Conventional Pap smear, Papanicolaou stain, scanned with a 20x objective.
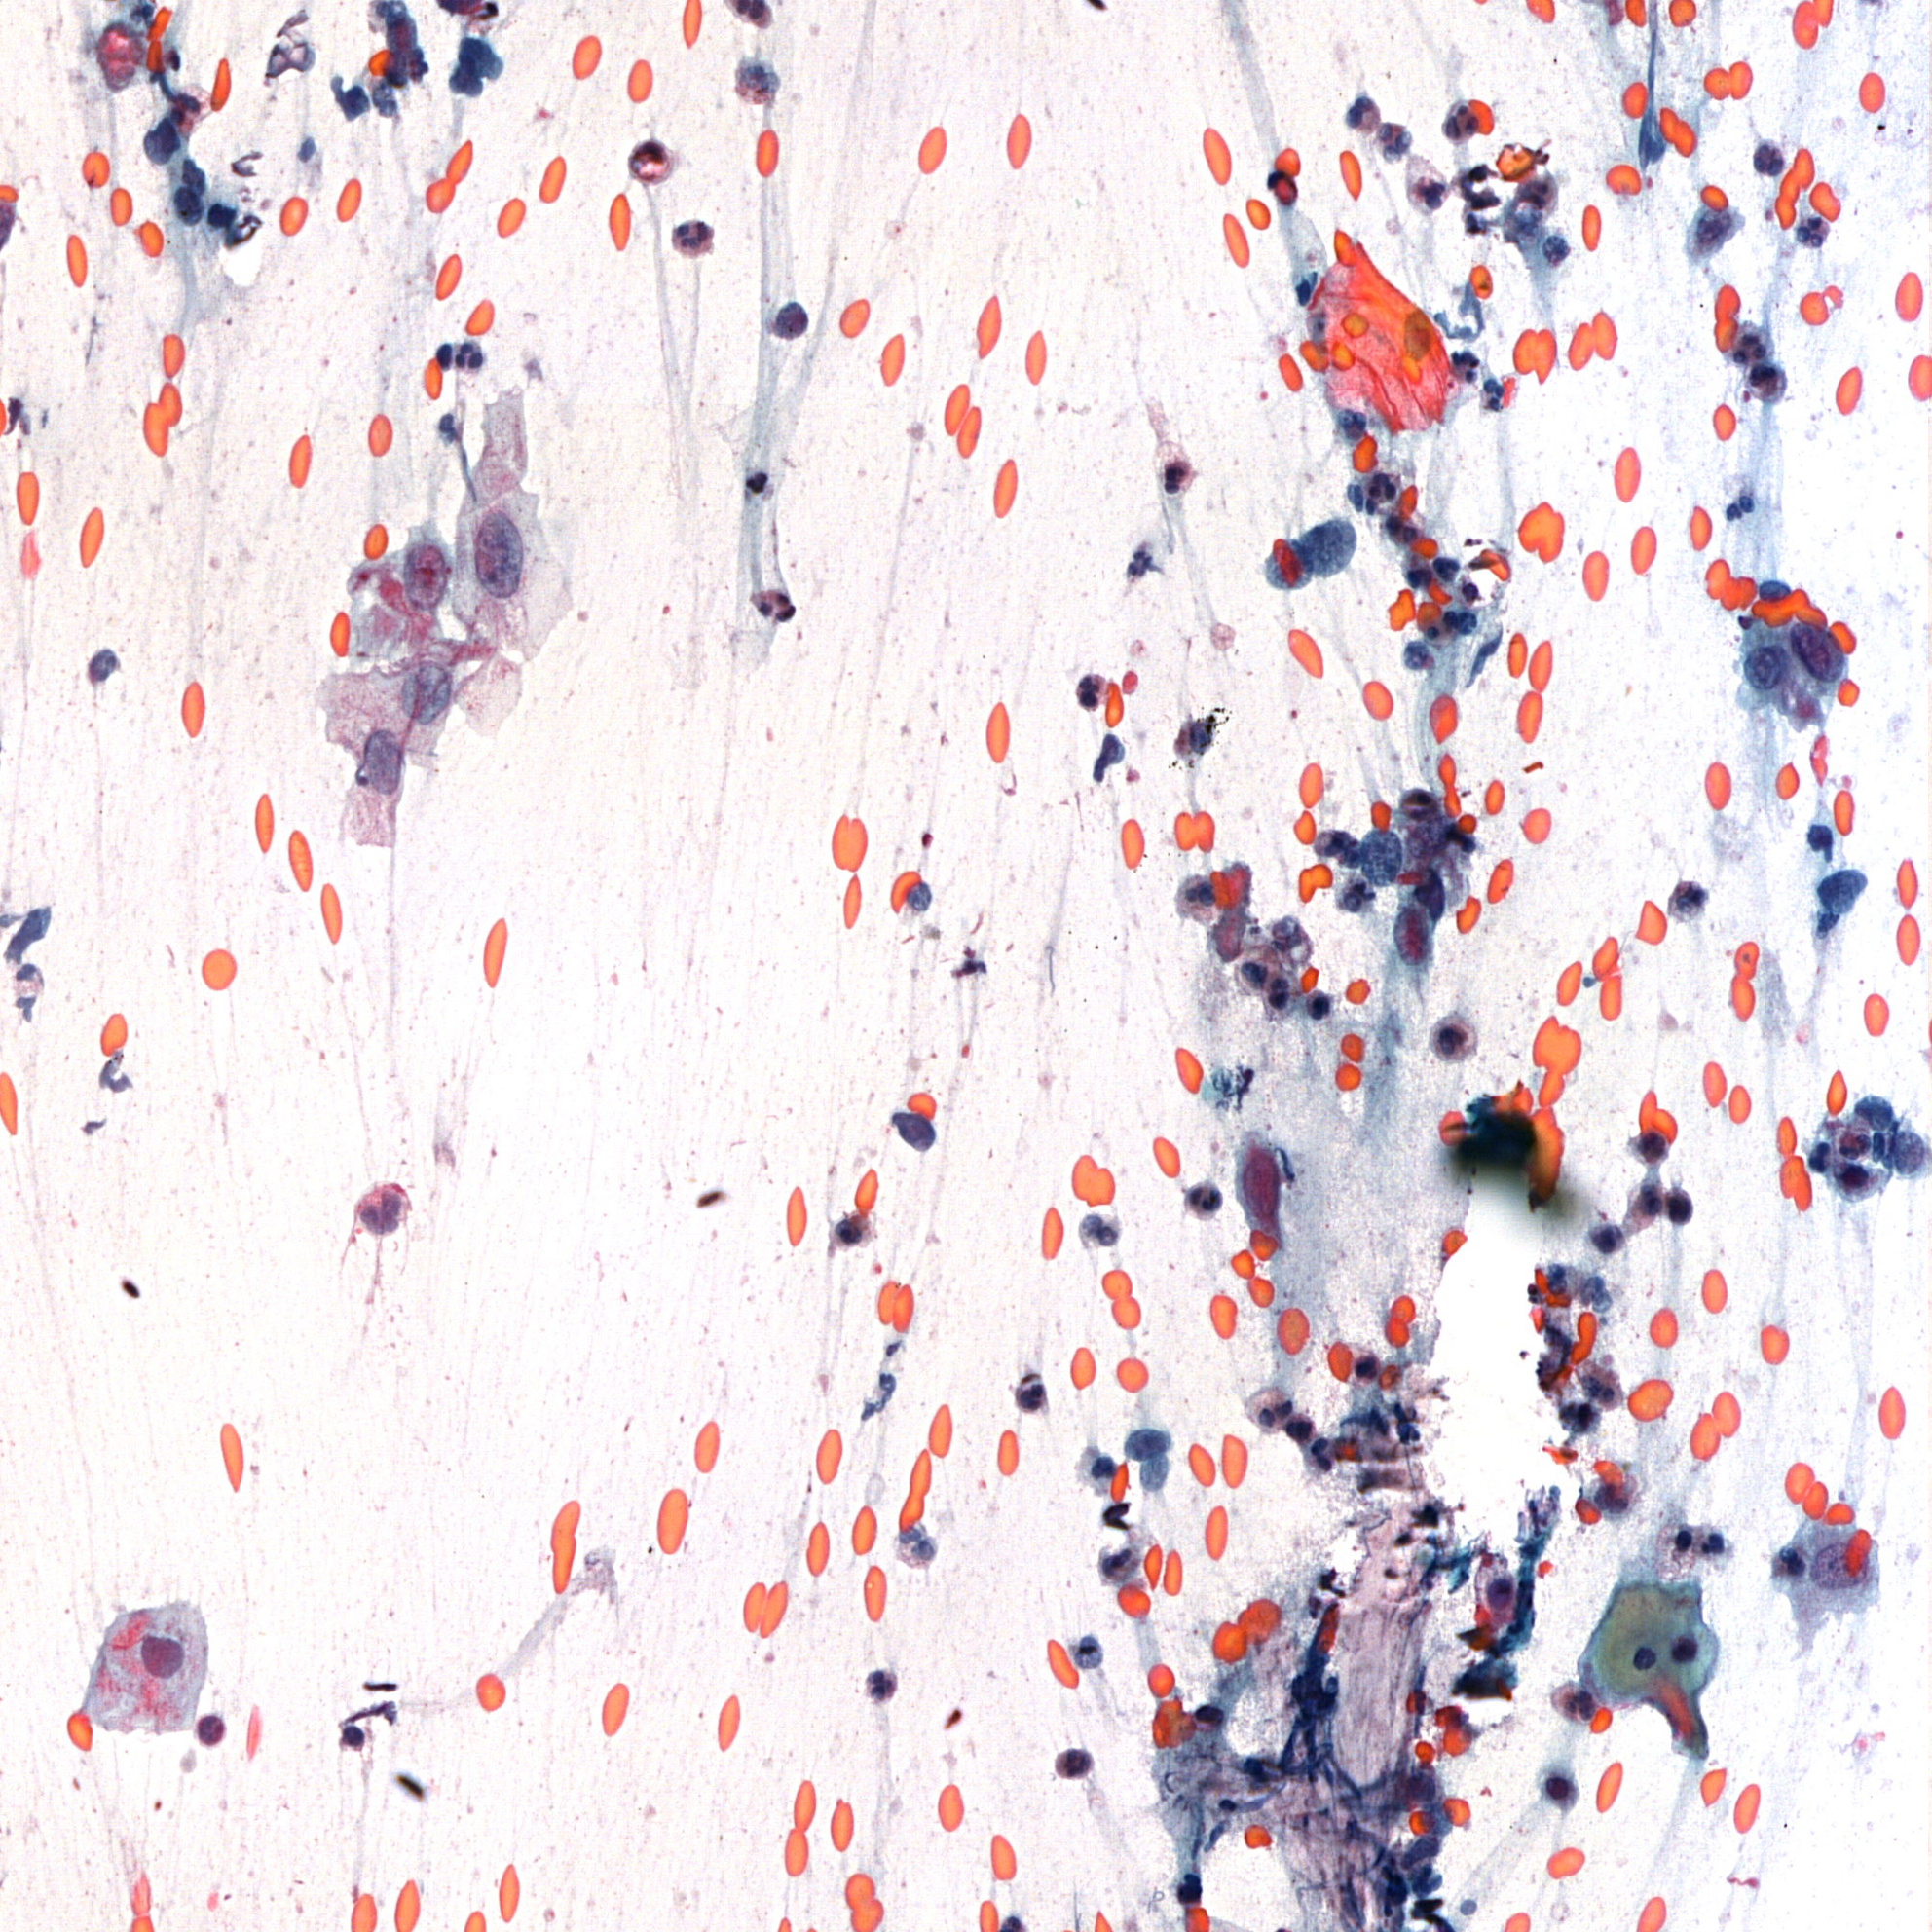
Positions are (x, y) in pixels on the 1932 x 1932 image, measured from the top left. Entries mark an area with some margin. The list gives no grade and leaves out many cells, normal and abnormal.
Abnormal cells (epithelial cell abnormality): (1382, 340); (1874, 666); (1382, 861); (1435, 894); (1861, 1578); (148, 1665)
Normal, NILM: (1645, 1636)